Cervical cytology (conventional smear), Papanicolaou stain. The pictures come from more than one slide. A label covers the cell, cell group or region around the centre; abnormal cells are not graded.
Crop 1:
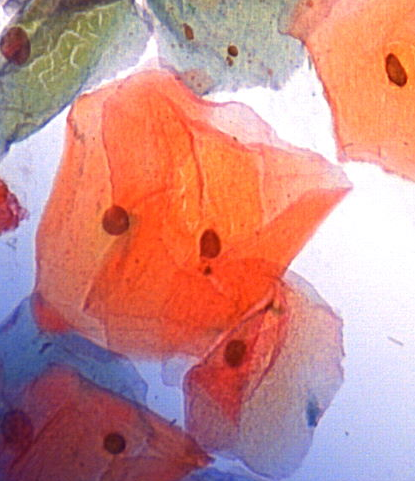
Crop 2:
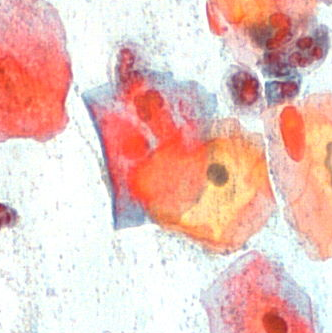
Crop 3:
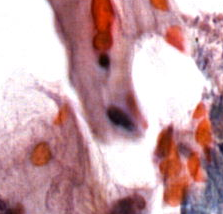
Crop 1: normal cells (NILM)
Crop 2: normal cells (NILM)
Crop 3: unsuitable for assessment